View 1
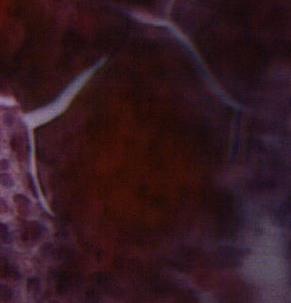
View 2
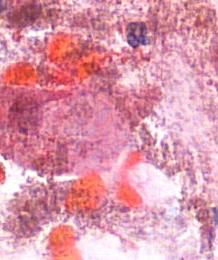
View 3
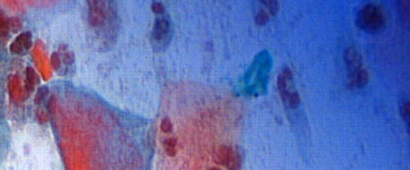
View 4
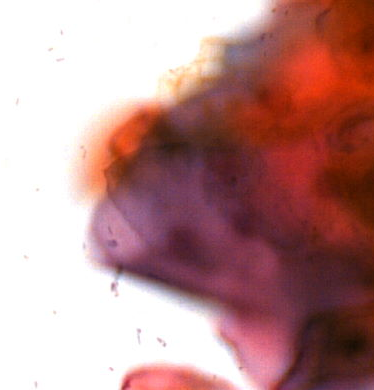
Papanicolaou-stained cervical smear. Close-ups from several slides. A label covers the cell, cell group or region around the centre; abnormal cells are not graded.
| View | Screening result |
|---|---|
| 1 | not suitable for evaluation |
| 2 | not suitable for evaluation |
| 3 | not suitable for evaluation |
| 4 | not suitable for evaluation |